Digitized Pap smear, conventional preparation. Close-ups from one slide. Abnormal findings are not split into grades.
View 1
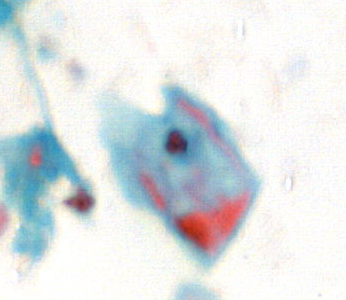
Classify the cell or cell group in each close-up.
Classified as unsuitable for assessment.
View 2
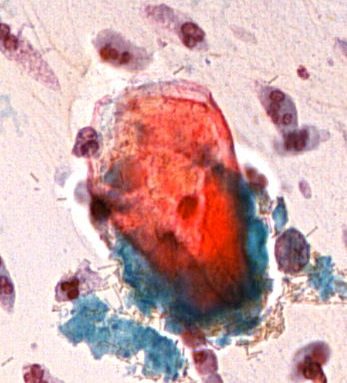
Interpretation: normal cells (NILM).
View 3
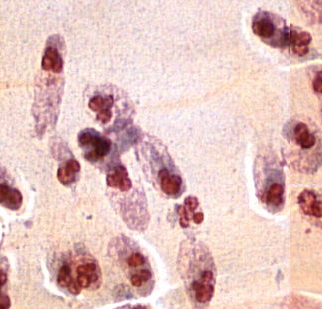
Interpretation: normal cells (NILM).
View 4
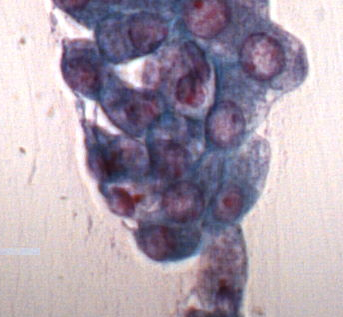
Interpretation: normal cells (NILM).
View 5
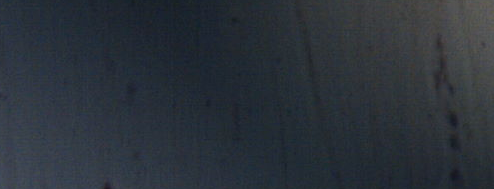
Read as unsuitable for assessment.
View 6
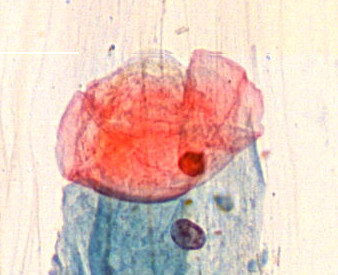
Normal cells (NILM).